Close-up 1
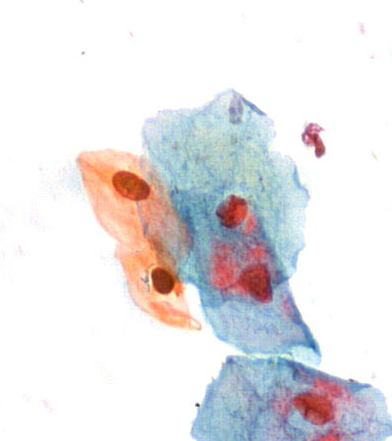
Cervical cytology (conventional smear), Papanicolaou stain.
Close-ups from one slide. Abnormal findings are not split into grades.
Screening result: normal cells (NILM)
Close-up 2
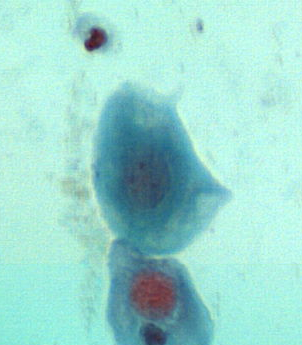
Screening result: abnormal epithelial cells
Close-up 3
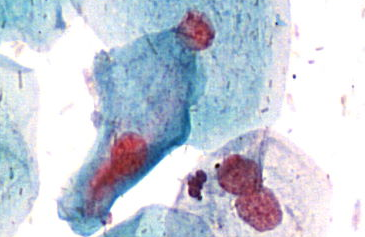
Screening result: abnormal epithelial cells
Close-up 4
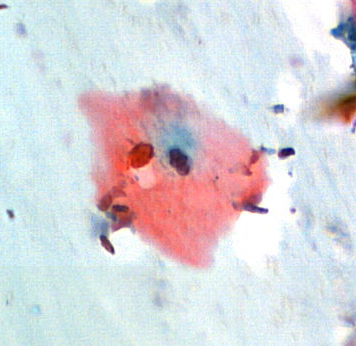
Screening result: normal cells (NILM)
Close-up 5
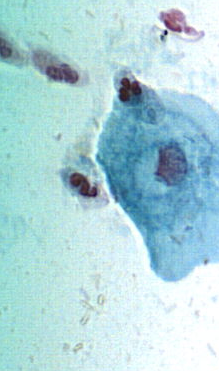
Screening result: normal cells (NILM)